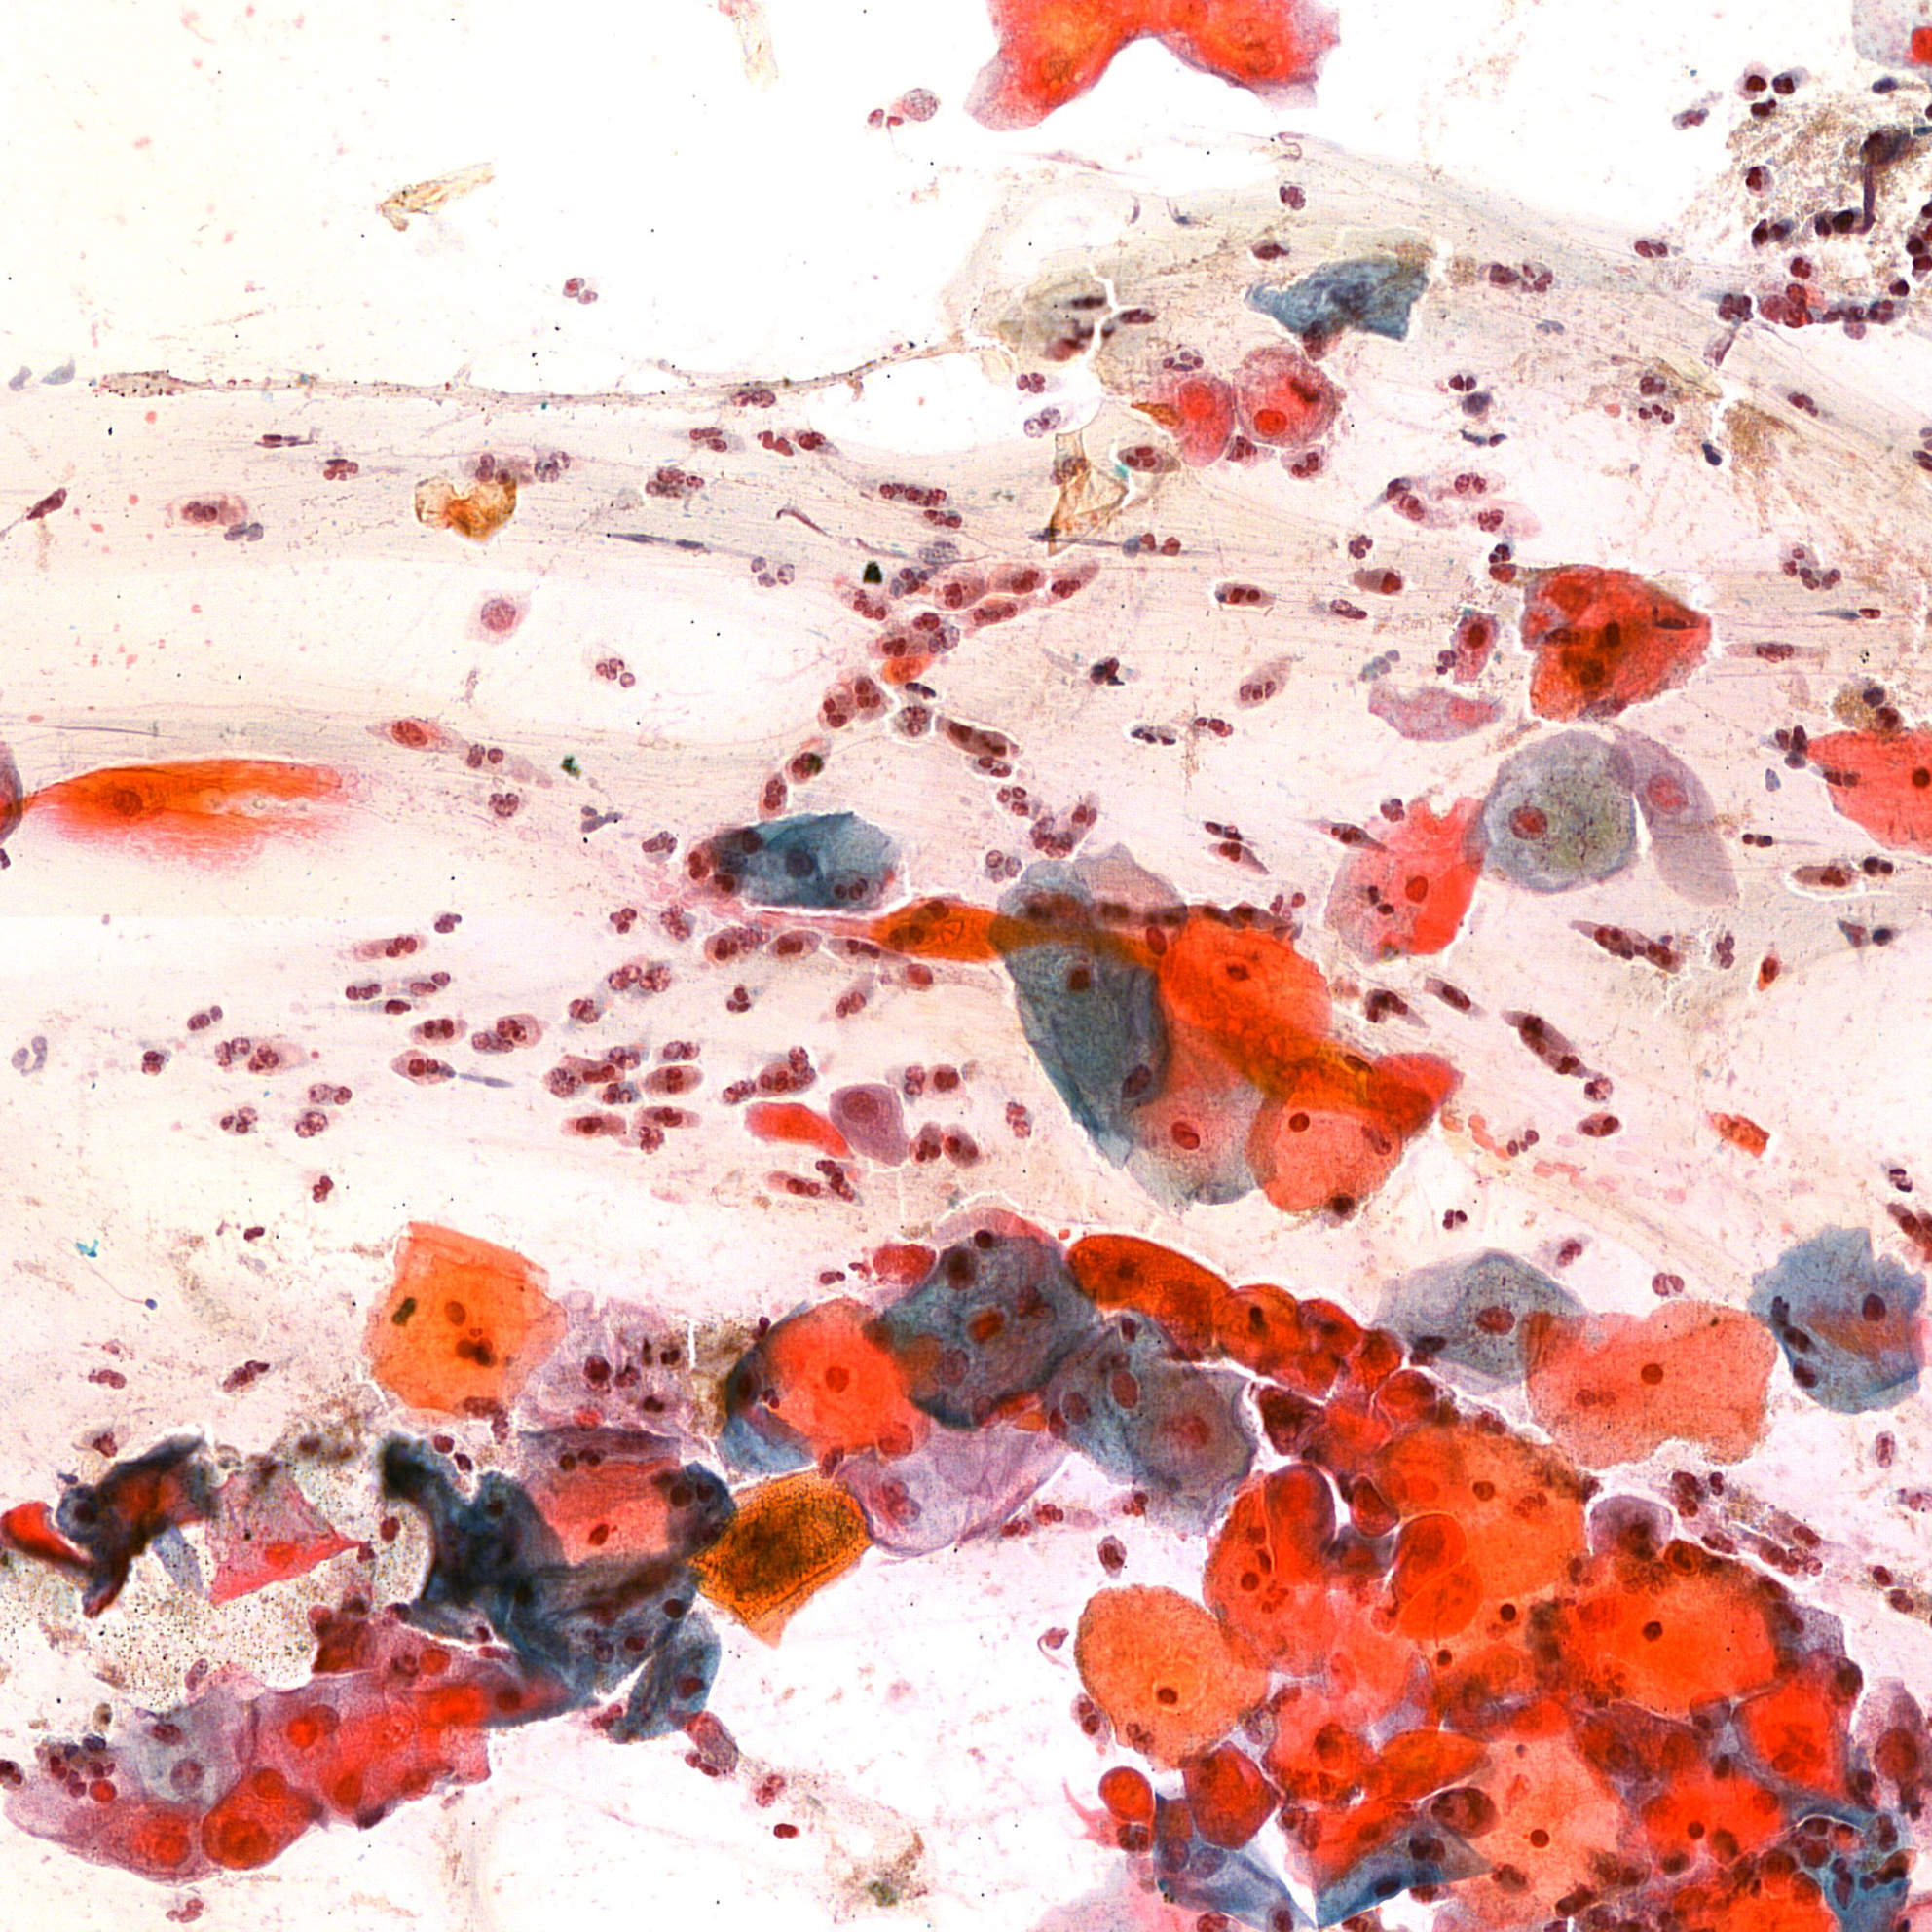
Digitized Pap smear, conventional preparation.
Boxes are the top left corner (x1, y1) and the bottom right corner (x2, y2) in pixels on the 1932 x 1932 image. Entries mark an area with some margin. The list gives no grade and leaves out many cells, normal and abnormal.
Epithelial cell abnormality: x1=1096, y1=296, x2=1356, y2=550
Normal, NILM: x1=1439, y1=484, x2=1800, y2=794; x1=18, y1=688, x2=260, y2=913; x1=1046, y1=829, x2=1523, y2=1310; x1=280, y1=1146, x2=661, y2=1515; x1=1439, y1=1227, x2=1884, y2=1554